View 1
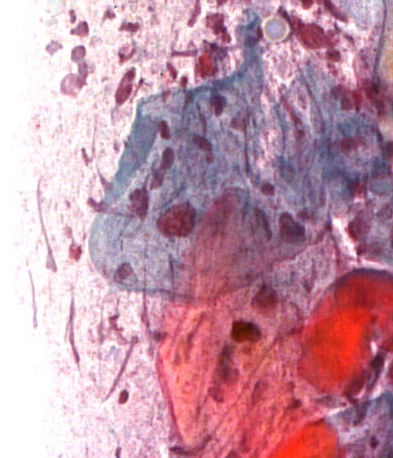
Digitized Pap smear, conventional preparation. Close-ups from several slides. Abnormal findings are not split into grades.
{"screening_result": "normal cells (NILM)"}
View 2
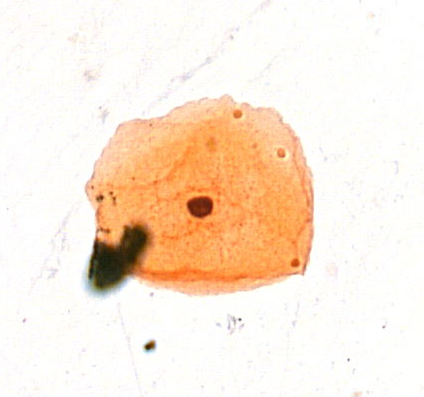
{"screening_result": "normal cells (NILM)"}
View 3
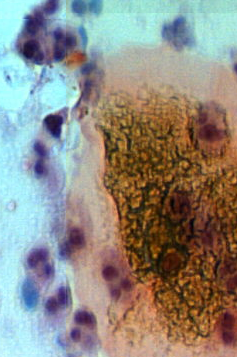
{"screening_result": "not interpretable"}
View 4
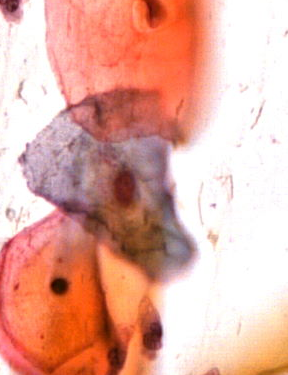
{"screening_result": "normal cells (NILM)"}
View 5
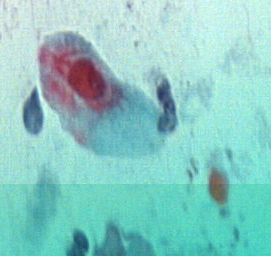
{"screening_result": "not interpretable"}
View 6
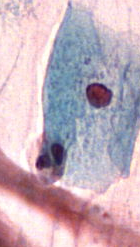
{"screening_result": "normal cells (NILM)"}
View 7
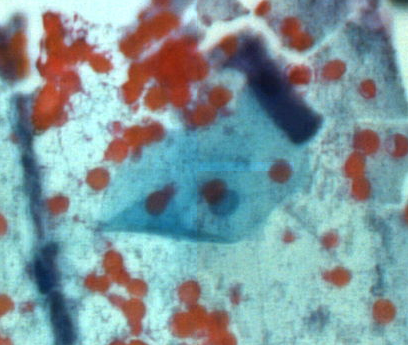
{"screening_result": "normal cells (NILM)"}
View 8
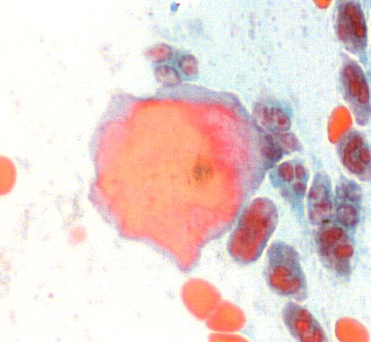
{"screening_result": "not interpretable"}